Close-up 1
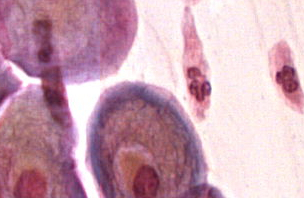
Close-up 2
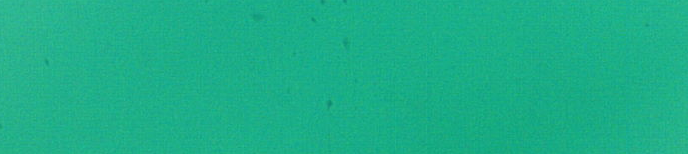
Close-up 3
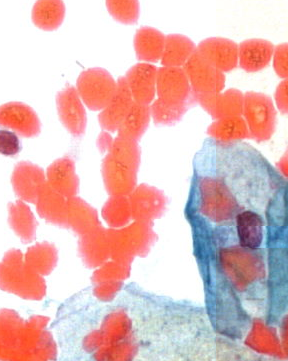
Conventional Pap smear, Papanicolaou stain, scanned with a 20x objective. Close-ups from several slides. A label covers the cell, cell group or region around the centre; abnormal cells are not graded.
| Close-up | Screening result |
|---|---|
| 1 | not interpretable |
| 2 | not interpretable |
| 3 | normal cells (NILM) |